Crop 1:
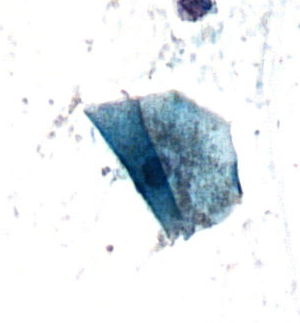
Conventional Pap smear, Papanicolaou stain, scanned with a 20x objective.
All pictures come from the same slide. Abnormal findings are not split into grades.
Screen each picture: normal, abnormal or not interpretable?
Interpretation: normal, NILM.
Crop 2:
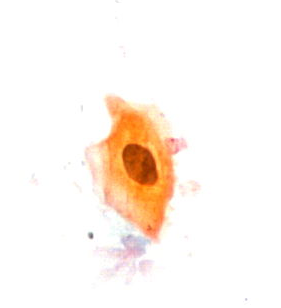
Seen here: epithelial cell abnormality.
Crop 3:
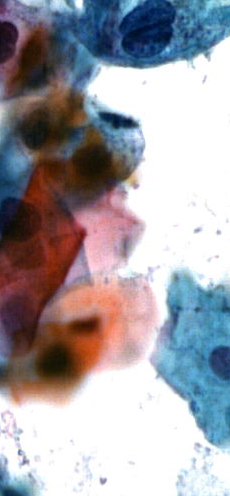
Seen here: epithelial cell abnormality.
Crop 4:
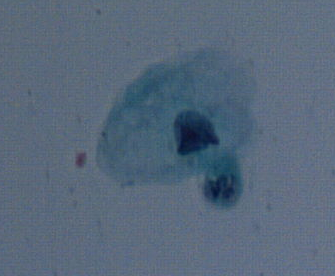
Seen here: normal, NILM.
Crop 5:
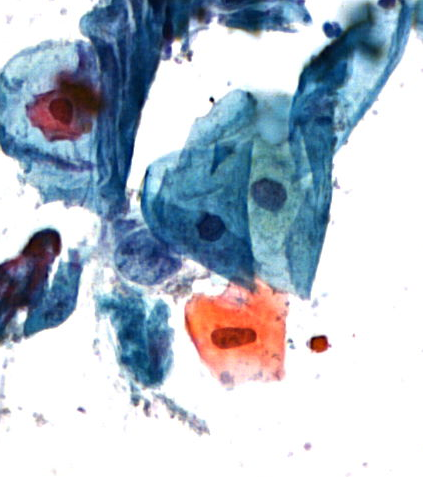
Read as epithelial cell abnormality.